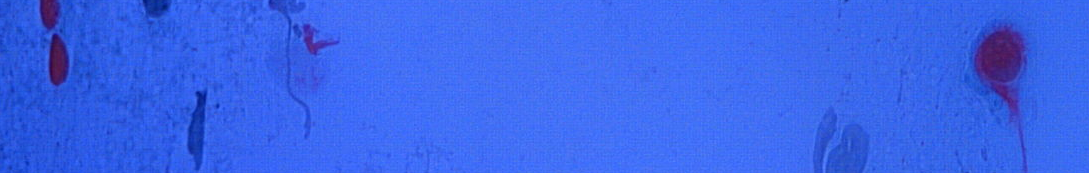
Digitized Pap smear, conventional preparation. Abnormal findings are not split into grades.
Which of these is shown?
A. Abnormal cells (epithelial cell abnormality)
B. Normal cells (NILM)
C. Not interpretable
C. Not interpretable